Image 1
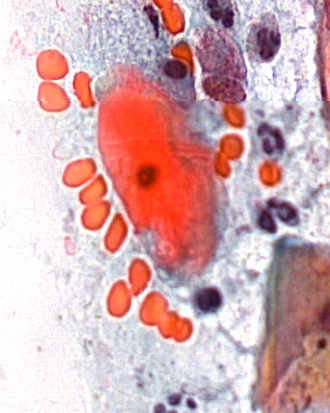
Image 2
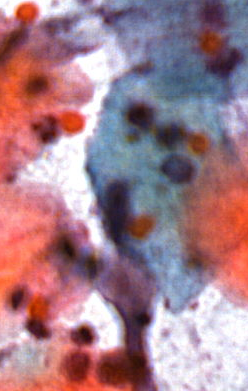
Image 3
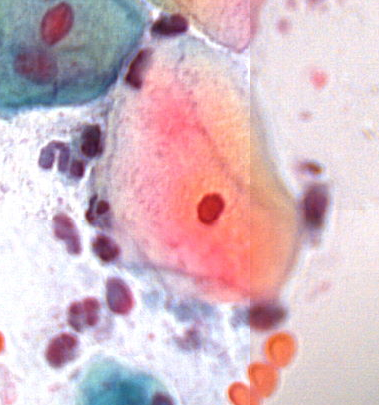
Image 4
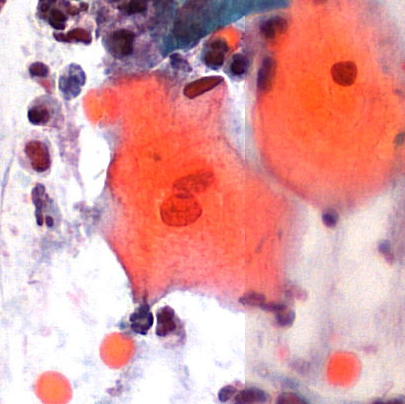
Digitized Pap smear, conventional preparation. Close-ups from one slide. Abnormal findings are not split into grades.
Image 1: negative for intraepithelial lesion or malignancy (NILM)
Image 2: negative for intraepithelial lesion or malignancy (NILM)
Image 3: negative for intraepithelial lesion or malignancy (NILM)
Image 4: negative for intraepithelial lesion or malignancy (NILM)